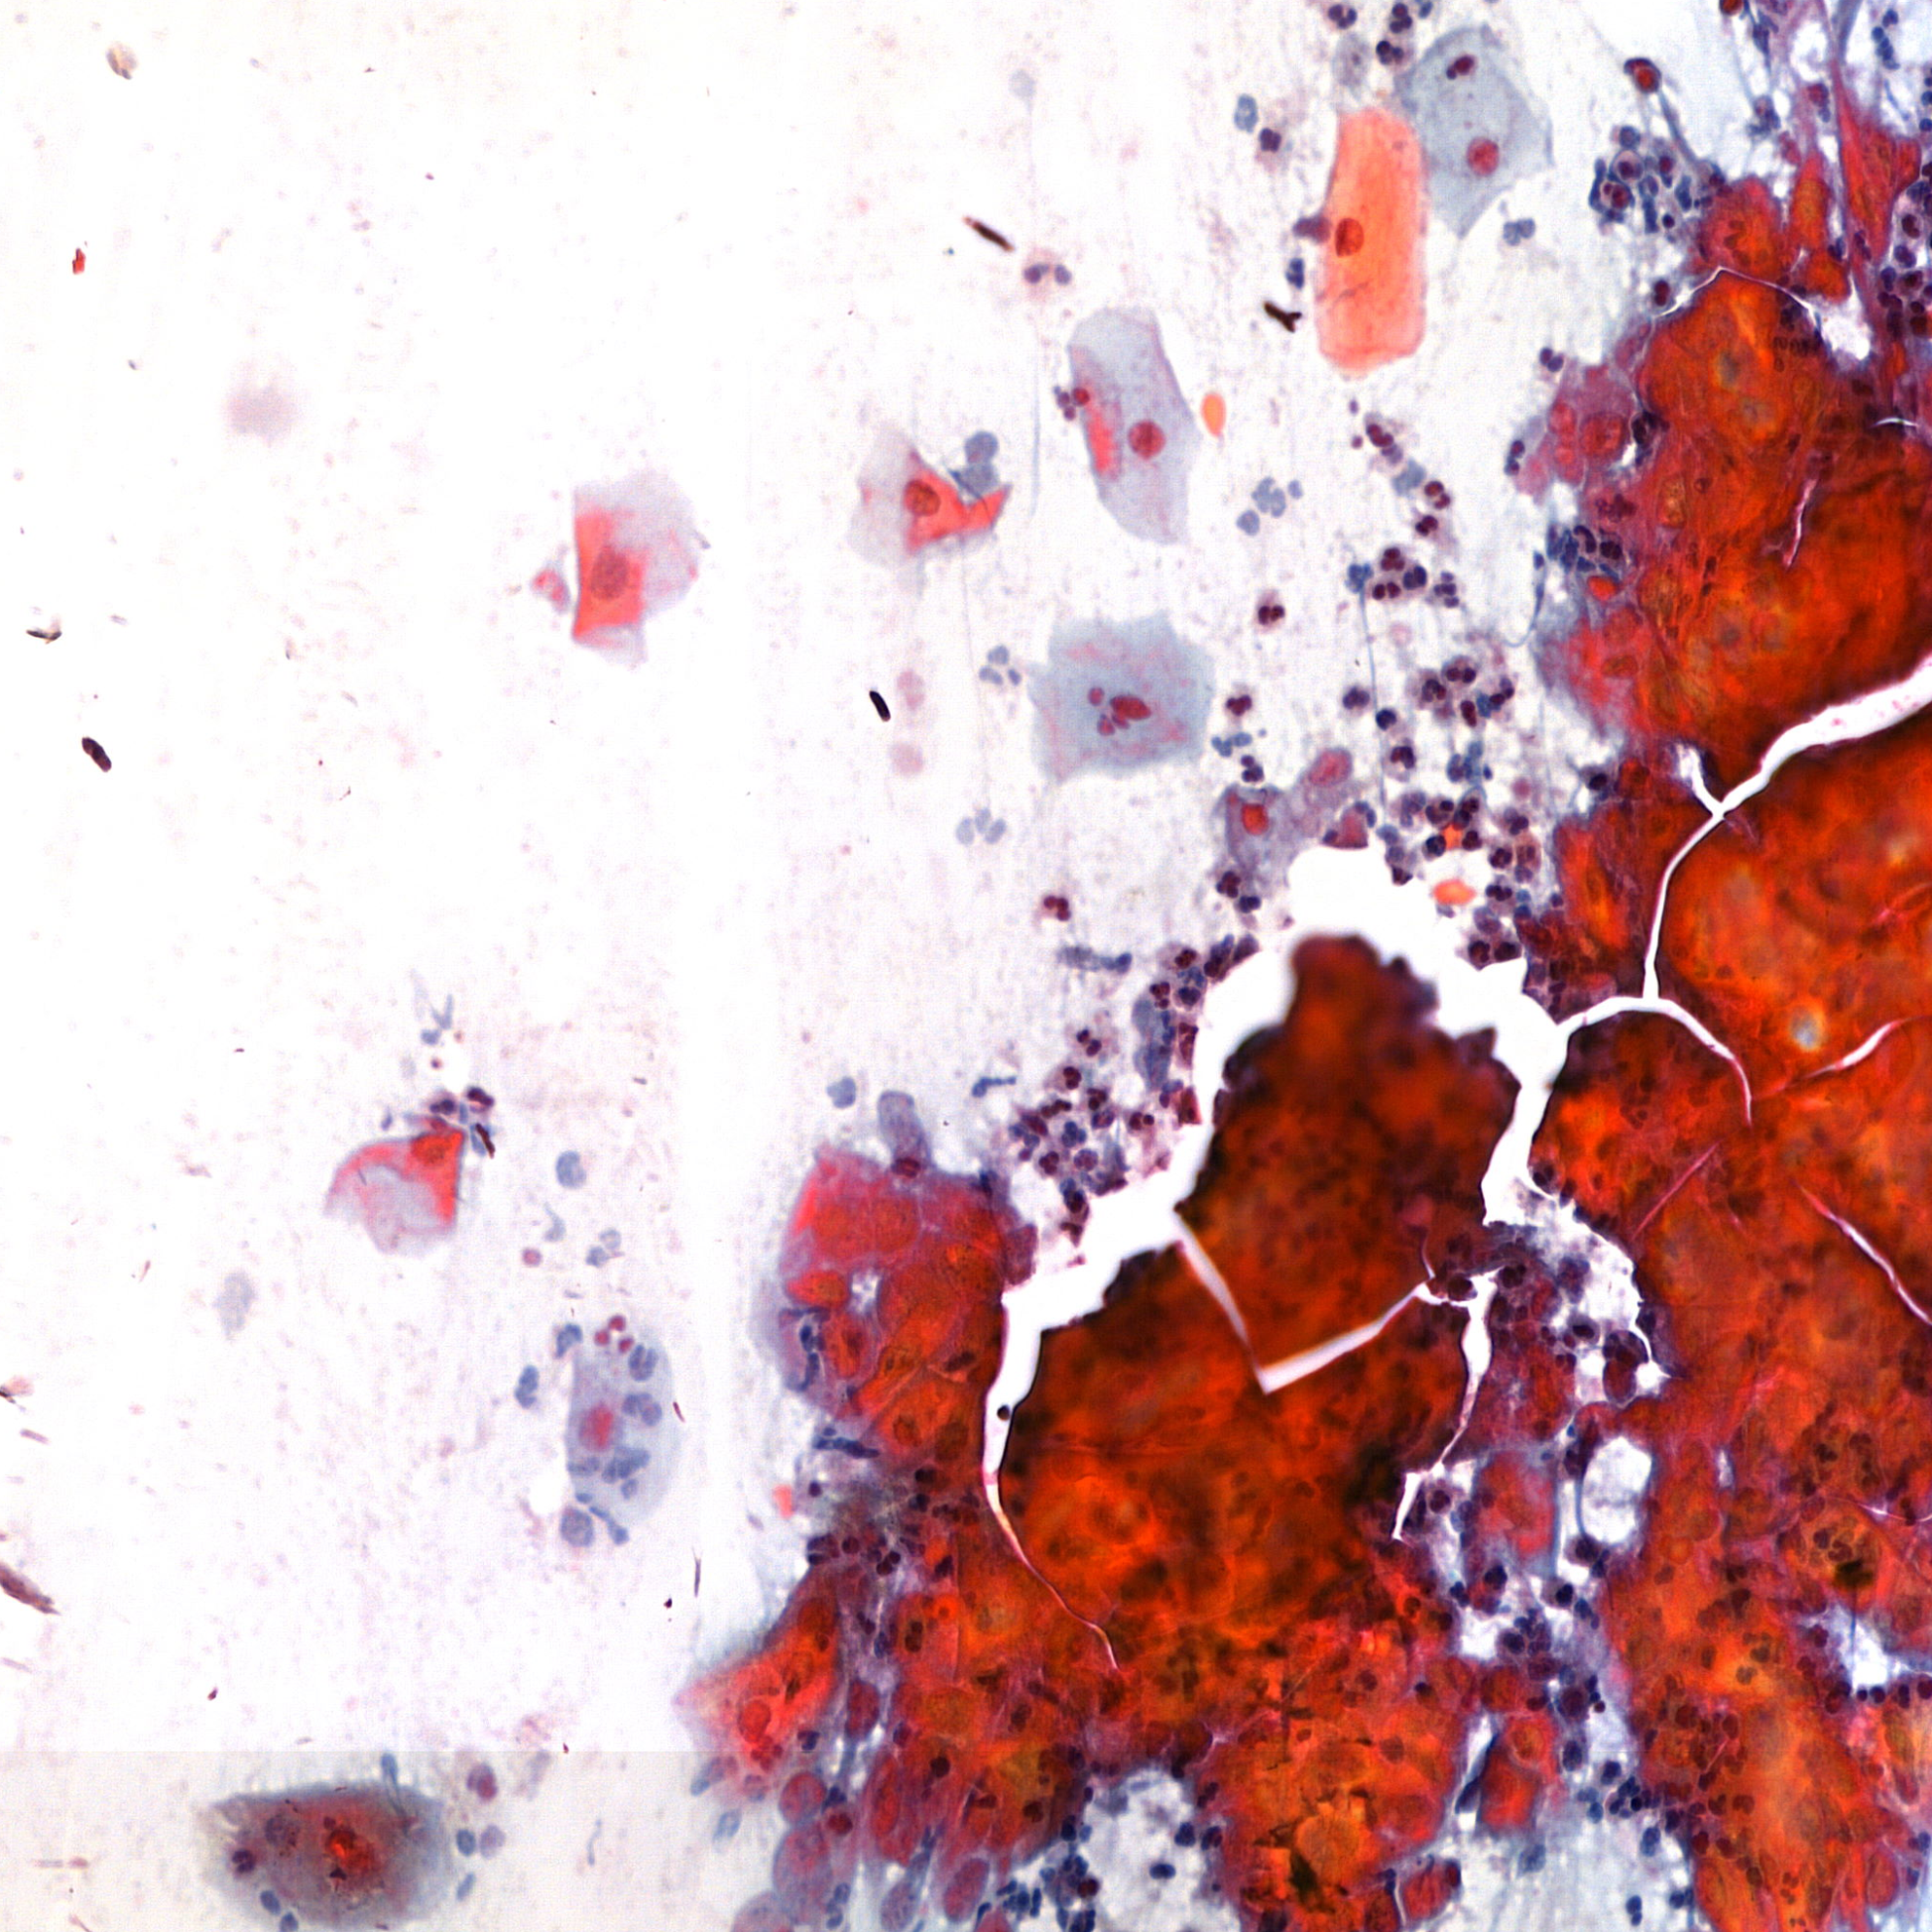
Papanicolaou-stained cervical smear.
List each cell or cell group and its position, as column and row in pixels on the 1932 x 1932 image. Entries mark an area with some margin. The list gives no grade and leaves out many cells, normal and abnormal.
Epithelial cell abnormality: column 774, row 1695
No epithelial abnormality (NILM): column 1378, row 239; column 1134, row 433; column 631, row 559; column 1129, row 689